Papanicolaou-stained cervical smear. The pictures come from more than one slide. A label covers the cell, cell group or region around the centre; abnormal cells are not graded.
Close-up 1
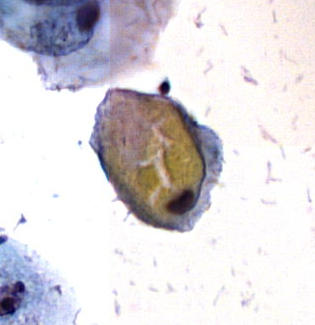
Classified as not suitable for evaluation.
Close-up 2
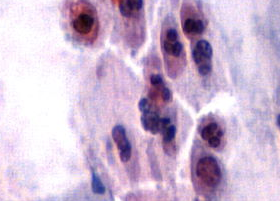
Negative for intraepithelial lesion or malignancy (NILM).
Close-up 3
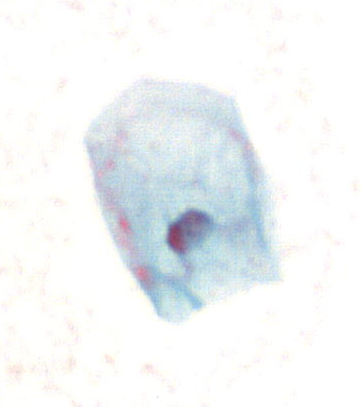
Interpretation: negative for intraepithelial lesion or malignancy (NILM).